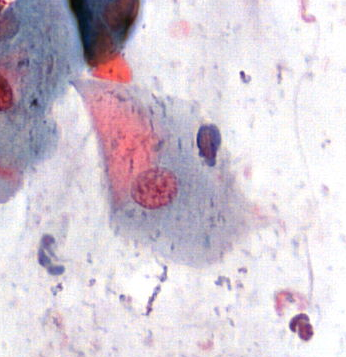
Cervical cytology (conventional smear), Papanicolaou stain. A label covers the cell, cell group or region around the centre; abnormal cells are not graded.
Classified as negative for intraepithelial lesion or malignancy (NILM).